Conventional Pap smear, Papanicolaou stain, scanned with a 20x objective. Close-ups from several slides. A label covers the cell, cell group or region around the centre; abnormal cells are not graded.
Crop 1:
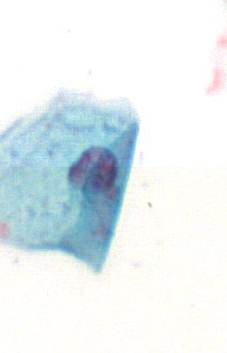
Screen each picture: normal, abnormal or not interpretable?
Seen here: negative for intraepithelial lesion or malignancy (NILM).
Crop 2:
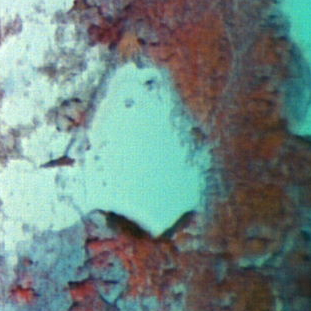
Not interpretable.
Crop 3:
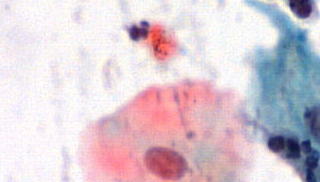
Seen here: not interpretable.
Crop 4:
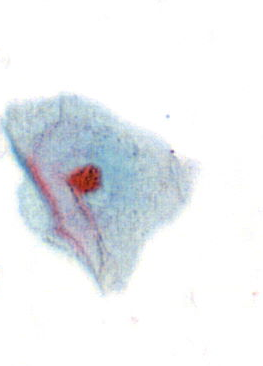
Classified as negative for intraepithelial lesion or malignancy (NILM).
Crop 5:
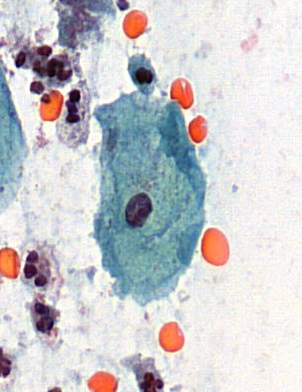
Read as negative for intraepithelial lesion or malignancy (NILM).
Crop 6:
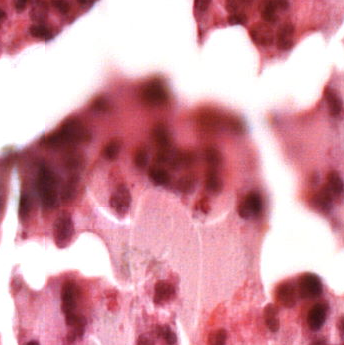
Interpretation: not interpretable.